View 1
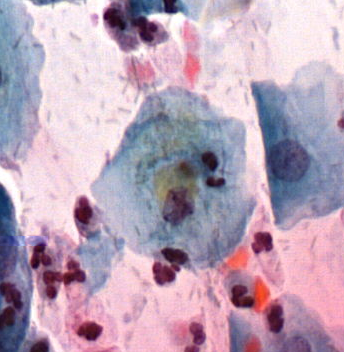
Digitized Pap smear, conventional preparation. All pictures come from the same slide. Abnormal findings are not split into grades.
Screening result: no epithelial abnormality (NILM)
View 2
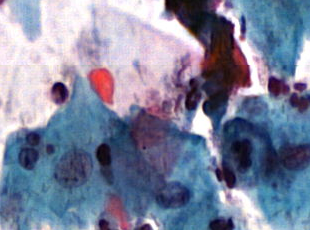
Screening result: abnormal cells (epithelial cell abnormality)
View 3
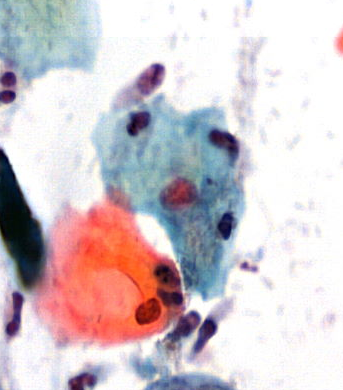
Screening result: no epithelial abnormality (NILM)
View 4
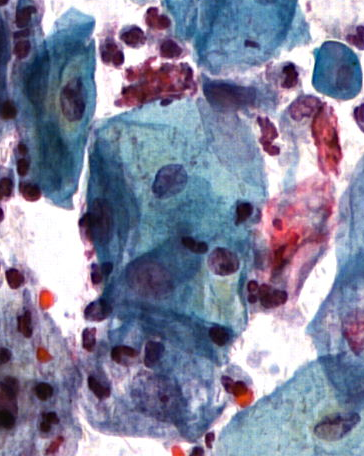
Screening result: abnormal cells (epithelial cell abnormality)